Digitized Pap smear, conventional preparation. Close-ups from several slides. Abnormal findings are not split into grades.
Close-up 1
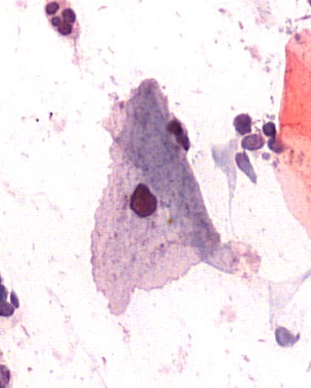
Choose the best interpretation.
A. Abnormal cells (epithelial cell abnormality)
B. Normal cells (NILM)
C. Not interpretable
B. Normal cells (NILM)
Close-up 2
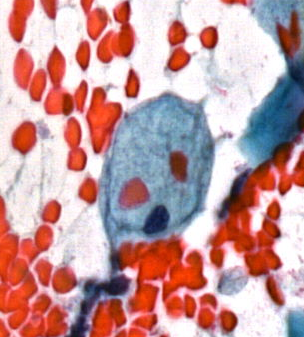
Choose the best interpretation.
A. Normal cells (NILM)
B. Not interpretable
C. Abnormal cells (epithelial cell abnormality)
A. Normal cells (NILM)
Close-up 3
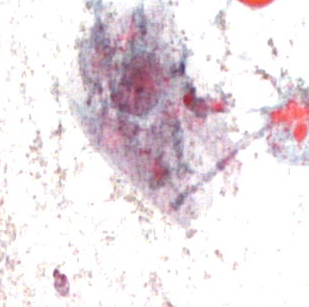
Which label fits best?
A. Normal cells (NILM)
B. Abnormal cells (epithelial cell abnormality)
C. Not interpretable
A. Normal cells (NILM)